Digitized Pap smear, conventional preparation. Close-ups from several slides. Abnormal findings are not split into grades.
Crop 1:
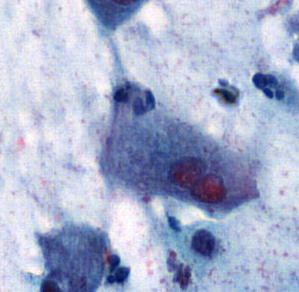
Screening result: normal, NILM
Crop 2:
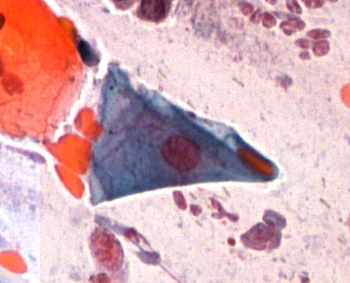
Screening result: normal, NILM
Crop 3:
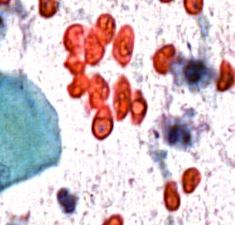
Screening result: not interpretable